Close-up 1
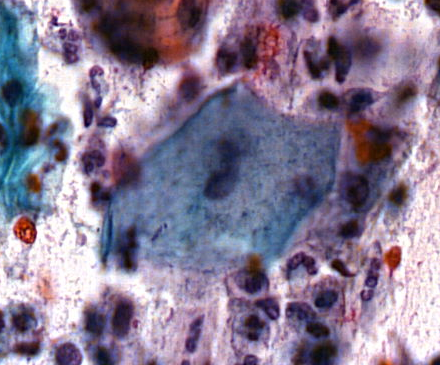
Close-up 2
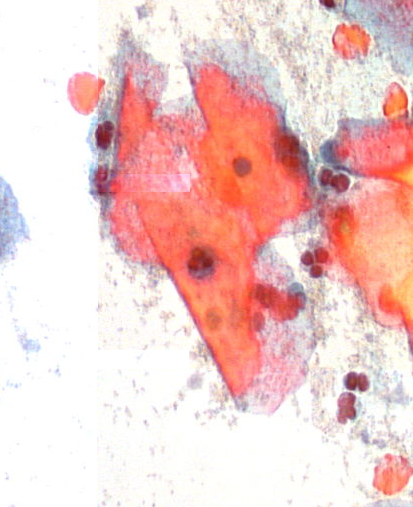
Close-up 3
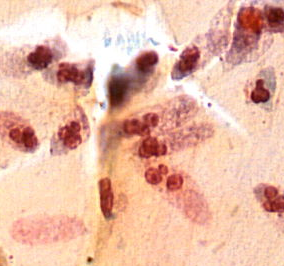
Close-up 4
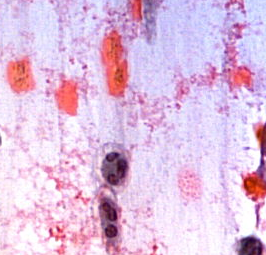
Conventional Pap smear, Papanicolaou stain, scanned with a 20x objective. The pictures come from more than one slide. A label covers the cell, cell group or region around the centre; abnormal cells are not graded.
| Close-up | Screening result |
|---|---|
| 1 | normal, NILM |
| 2 | normal, NILM |
| 3 | not suitable for evaluation |
| 4 | not suitable for evaluation |